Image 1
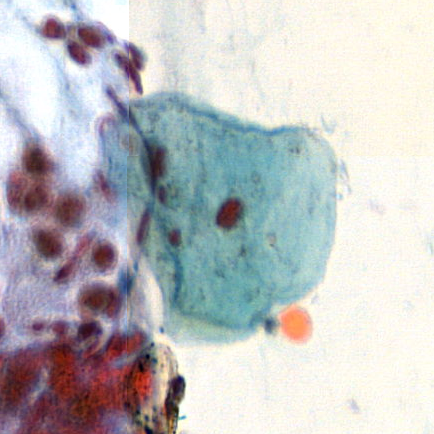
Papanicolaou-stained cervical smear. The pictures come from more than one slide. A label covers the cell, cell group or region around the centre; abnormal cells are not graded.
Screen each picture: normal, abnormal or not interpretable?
Interpretation: negative for intraepithelial lesion or malignancy (NILM).
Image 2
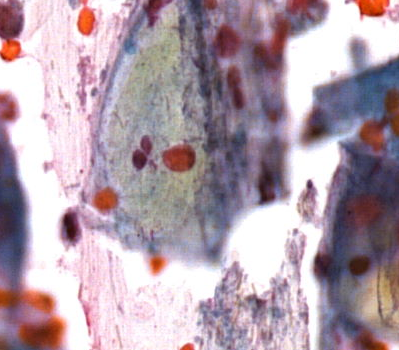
Interpretation: negative for intraepithelial lesion or malignancy (NILM).
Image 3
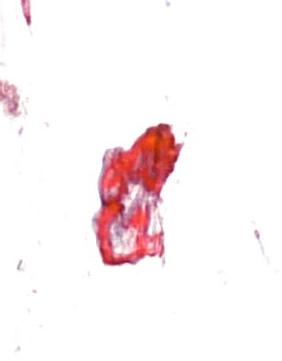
Unsuitable for assessment.
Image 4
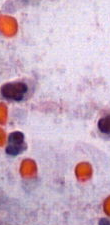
Interpretation: unsuitable for assessment.
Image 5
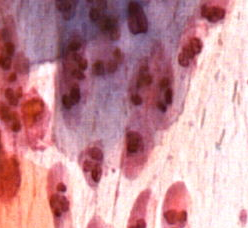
Seen here: unsuitable for assessment.
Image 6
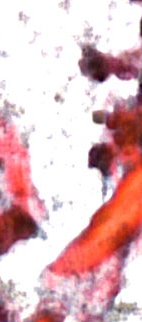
Read as unsuitable for assessment.
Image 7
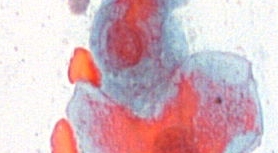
Seen here: negative for intraepithelial lesion or malignancy (NILM).
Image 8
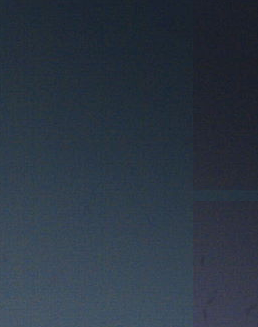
Interpretation: unsuitable for assessment.